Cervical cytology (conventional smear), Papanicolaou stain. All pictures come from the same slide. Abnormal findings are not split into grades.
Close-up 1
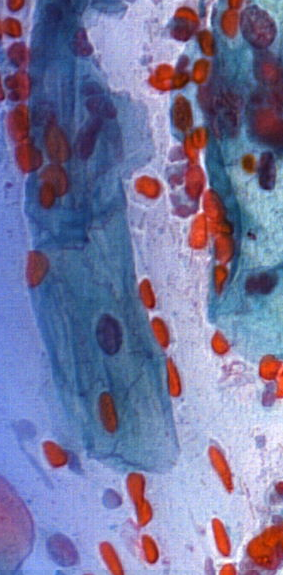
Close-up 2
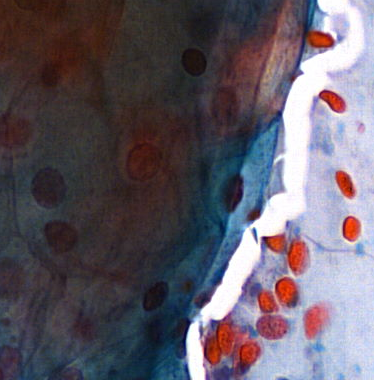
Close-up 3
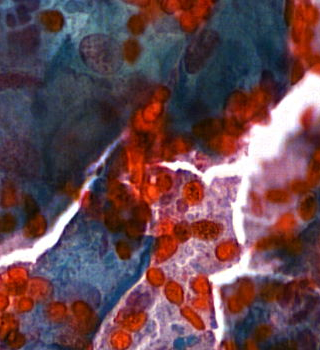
Close-up 1: normal cells (NILM)
Close-up 2: normal cells (NILM)
Close-up 3: abnormal cells (epithelial cell abnormality)